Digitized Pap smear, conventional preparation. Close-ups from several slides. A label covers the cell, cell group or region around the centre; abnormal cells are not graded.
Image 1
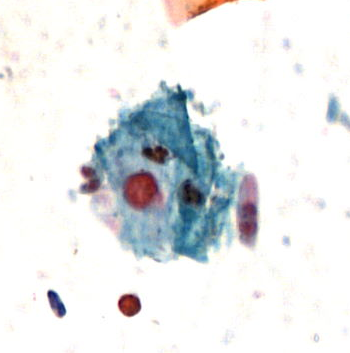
Seen here: normal, NILM.
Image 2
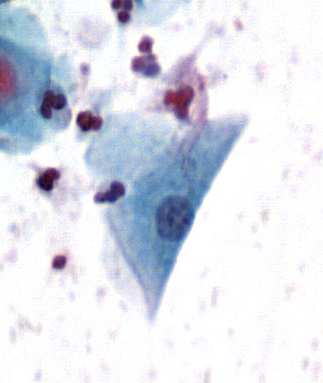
Seen here: normal, NILM.
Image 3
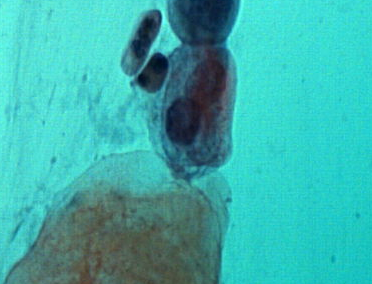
Read as abnormal epithelial cells.
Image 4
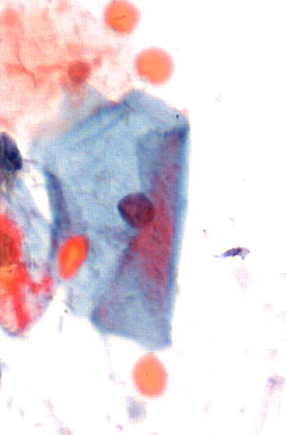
Seen here: normal, NILM.